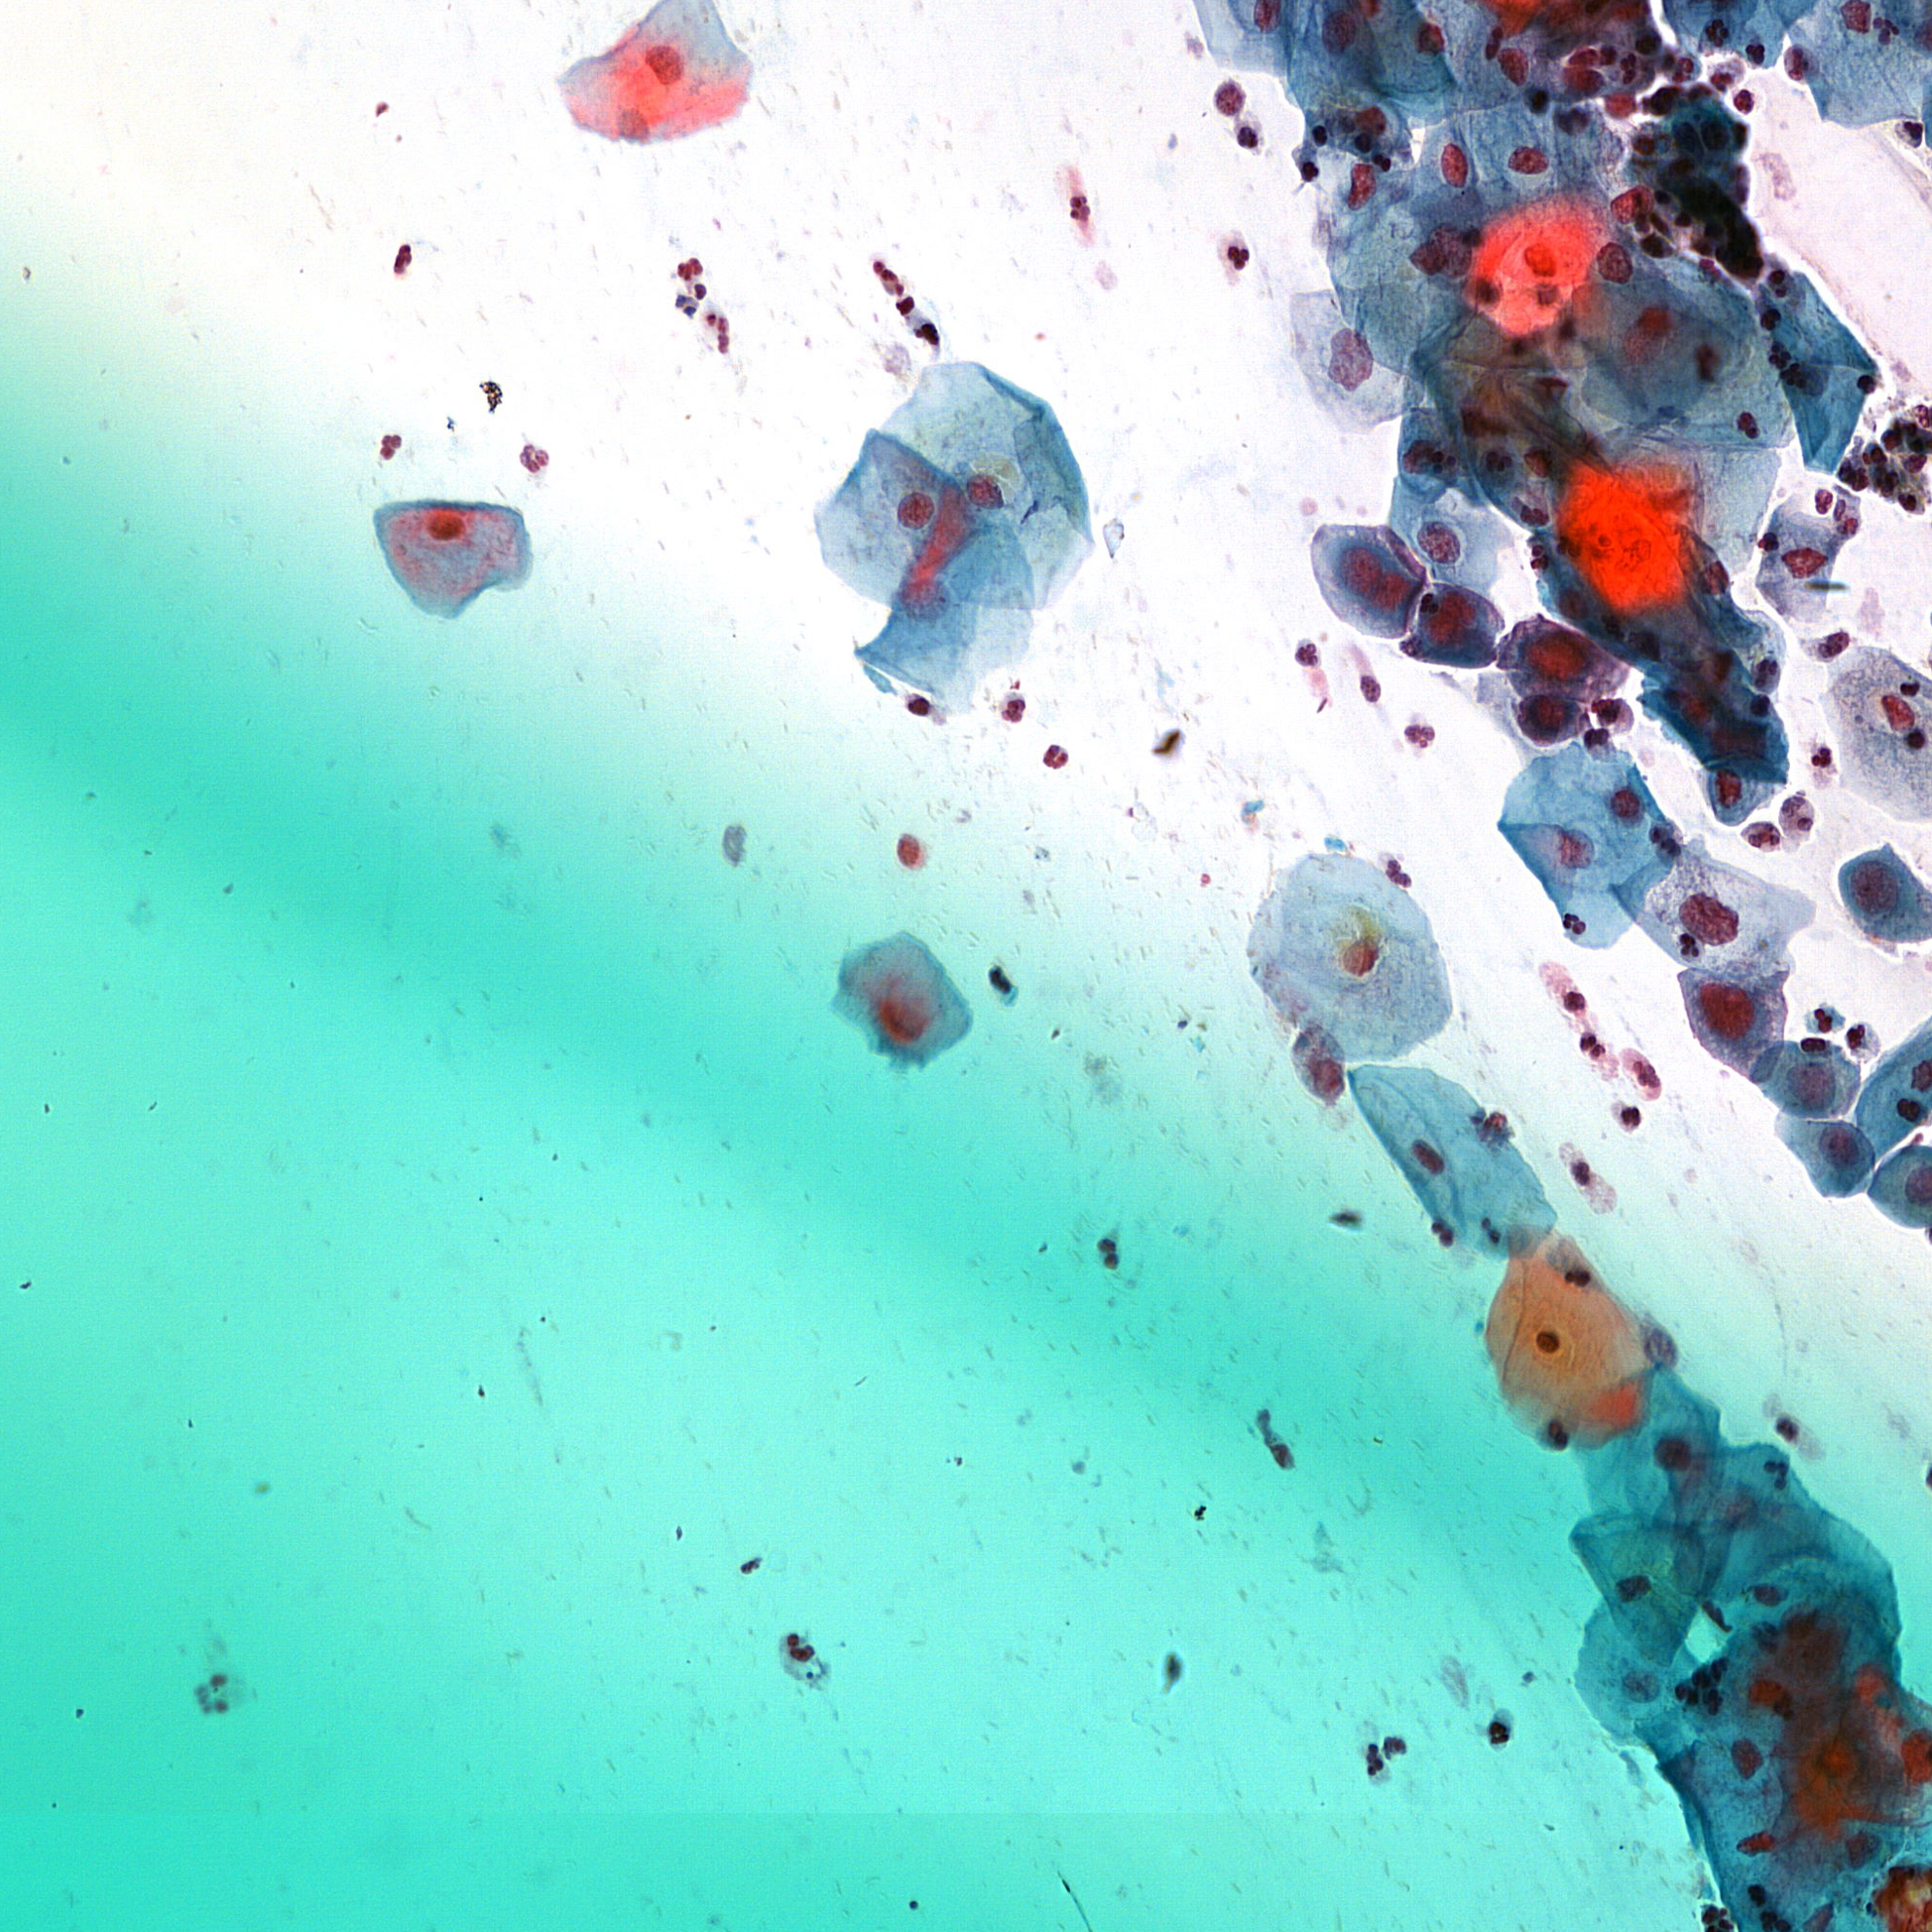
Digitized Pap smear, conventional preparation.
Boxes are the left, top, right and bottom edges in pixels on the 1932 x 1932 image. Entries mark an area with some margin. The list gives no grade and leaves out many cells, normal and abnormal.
Negative for intraepithelial lesion or malignancy (NILM) at left=721, top=270, right=1174, bottom=795
Abnormal cells (epithelial cell abnormality) at left=1411, top=641, right=1807, bottom=1028
Negative for intraepithelial lesion or malignancy (NILM) at left=1169, top=755, right=1534, bottom=1134
Negative for intraepithelial lesion or malignancy (NILM) at left=1266, top=981, right=1626, bottom=1351